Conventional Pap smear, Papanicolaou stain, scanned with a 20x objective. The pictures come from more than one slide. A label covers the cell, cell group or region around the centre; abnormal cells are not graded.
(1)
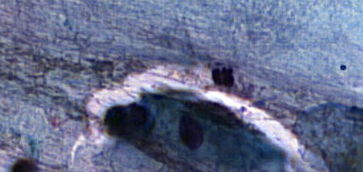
Interpretation: not interpretable.
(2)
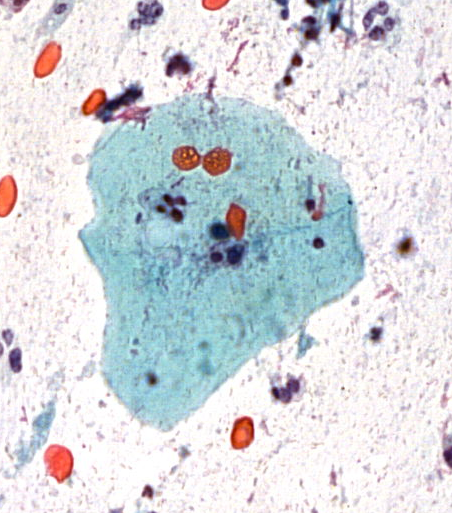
Seen here: normal cells (NILM).
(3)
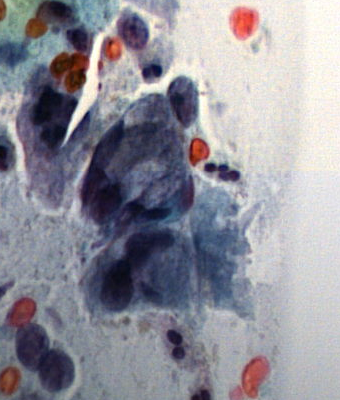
Seen here: normal cells (NILM).
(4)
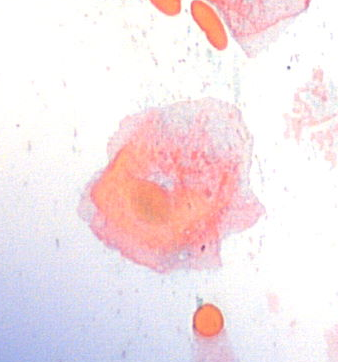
Read as not interpretable.